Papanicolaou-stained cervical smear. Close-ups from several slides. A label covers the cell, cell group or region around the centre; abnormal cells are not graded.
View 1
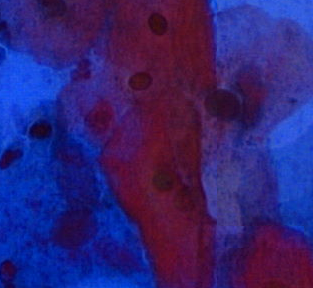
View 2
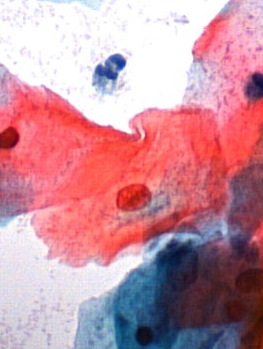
{"view_1": "not interpretable", "view_2": "normal cells (NILM)"}